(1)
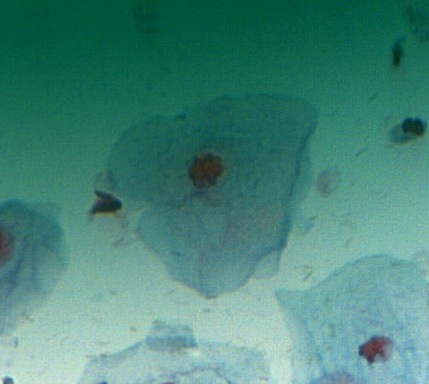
Papanicolaou-stained cervical smear.
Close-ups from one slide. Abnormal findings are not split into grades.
{"screening_result": "normal cells (NILM)"}
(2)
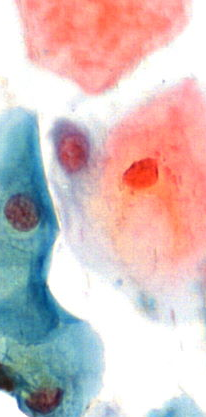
{"screening_result": "normal cells (NILM)"}
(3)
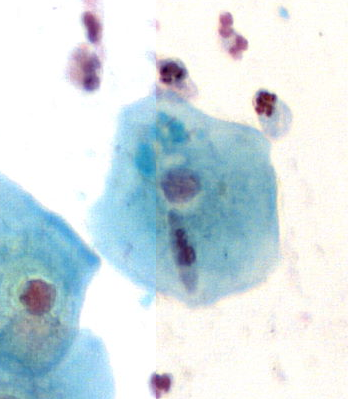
{"screening_result": "normal cells (NILM)"}